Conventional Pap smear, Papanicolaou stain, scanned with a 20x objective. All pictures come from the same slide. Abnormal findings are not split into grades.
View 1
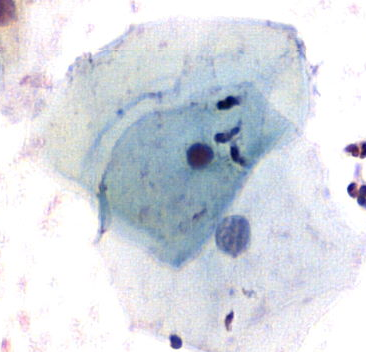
Screening result: normal cells (NILM)
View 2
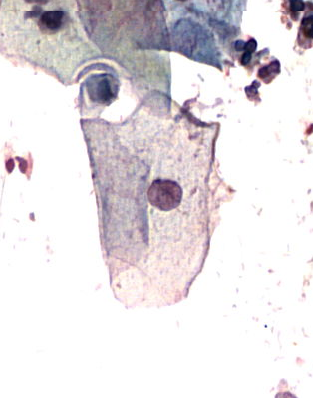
Screening result: normal cells (NILM)
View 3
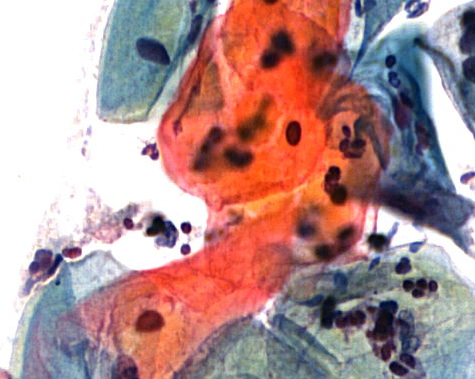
Screening result: normal cells (NILM)
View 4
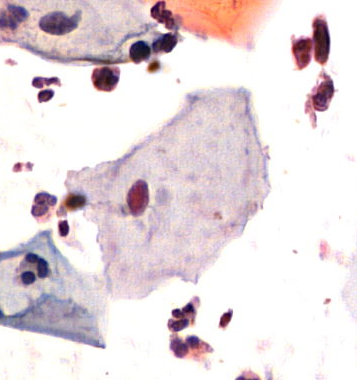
Screening result: normal cells (NILM)